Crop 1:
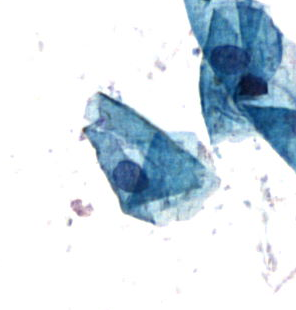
Cervical cytology (conventional smear), Papanicolaou stain.
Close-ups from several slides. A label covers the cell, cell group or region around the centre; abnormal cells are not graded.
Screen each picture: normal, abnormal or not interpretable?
Read as negative for intraepithelial lesion or malignancy (NILM).
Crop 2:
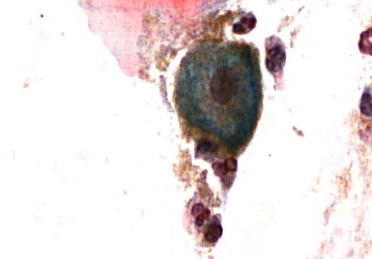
Interpretation: negative for intraepithelial lesion or malignancy (NILM).
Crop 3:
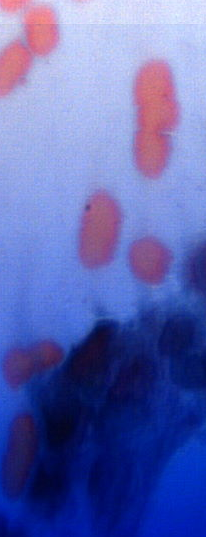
Read as epithelial cell abnormality.
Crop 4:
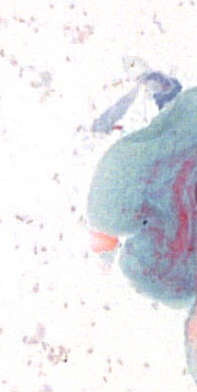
Unsuitable for assessment.